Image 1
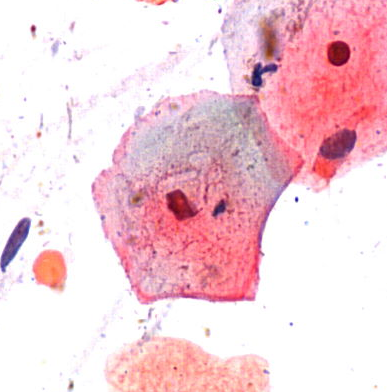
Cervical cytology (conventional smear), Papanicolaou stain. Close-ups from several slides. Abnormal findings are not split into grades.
Read as normal cells (NILM).
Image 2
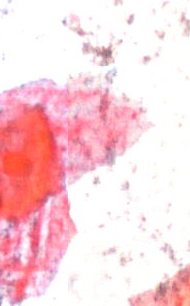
Classified as not suitable for evaluation.
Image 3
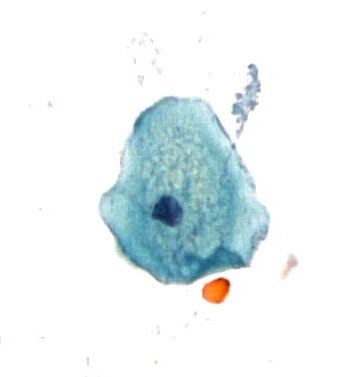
Interpretation: normal cells (NILM).
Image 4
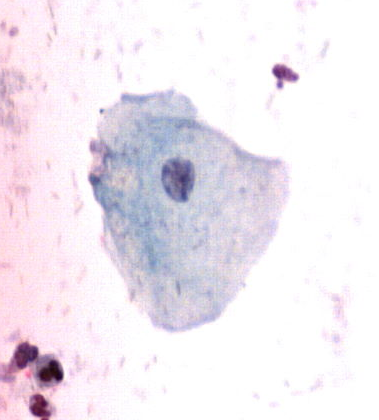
Normal cells (NILM).
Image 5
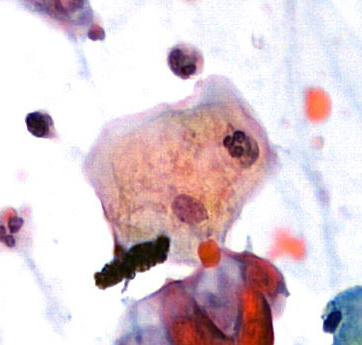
Classified as normal cells (NILM).
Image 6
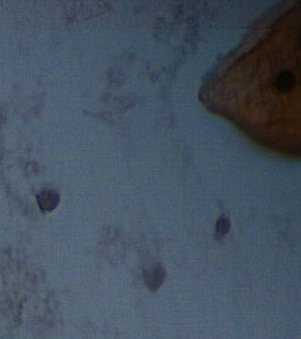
Seen here: not suitable for evaluation.
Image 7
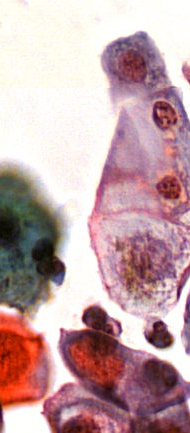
Seen here: abnormal epithelial cells.
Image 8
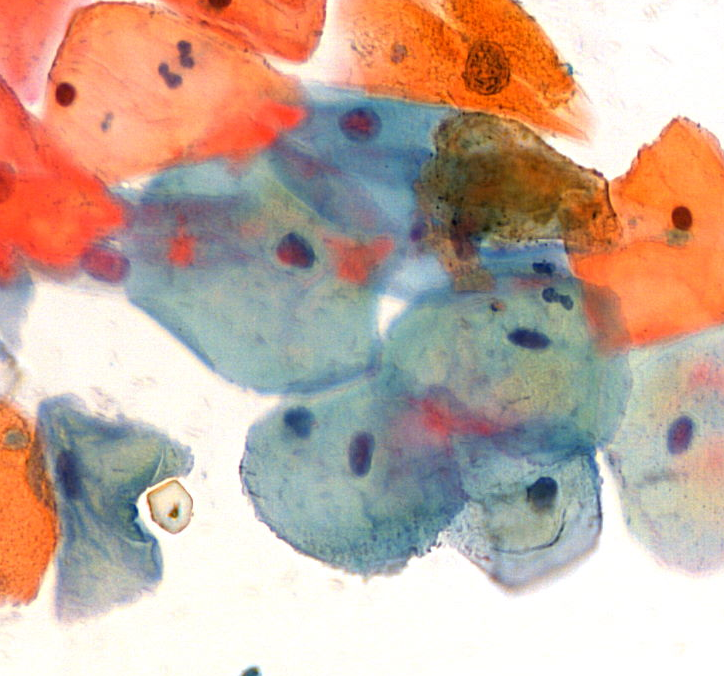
Normal cells (NILM).